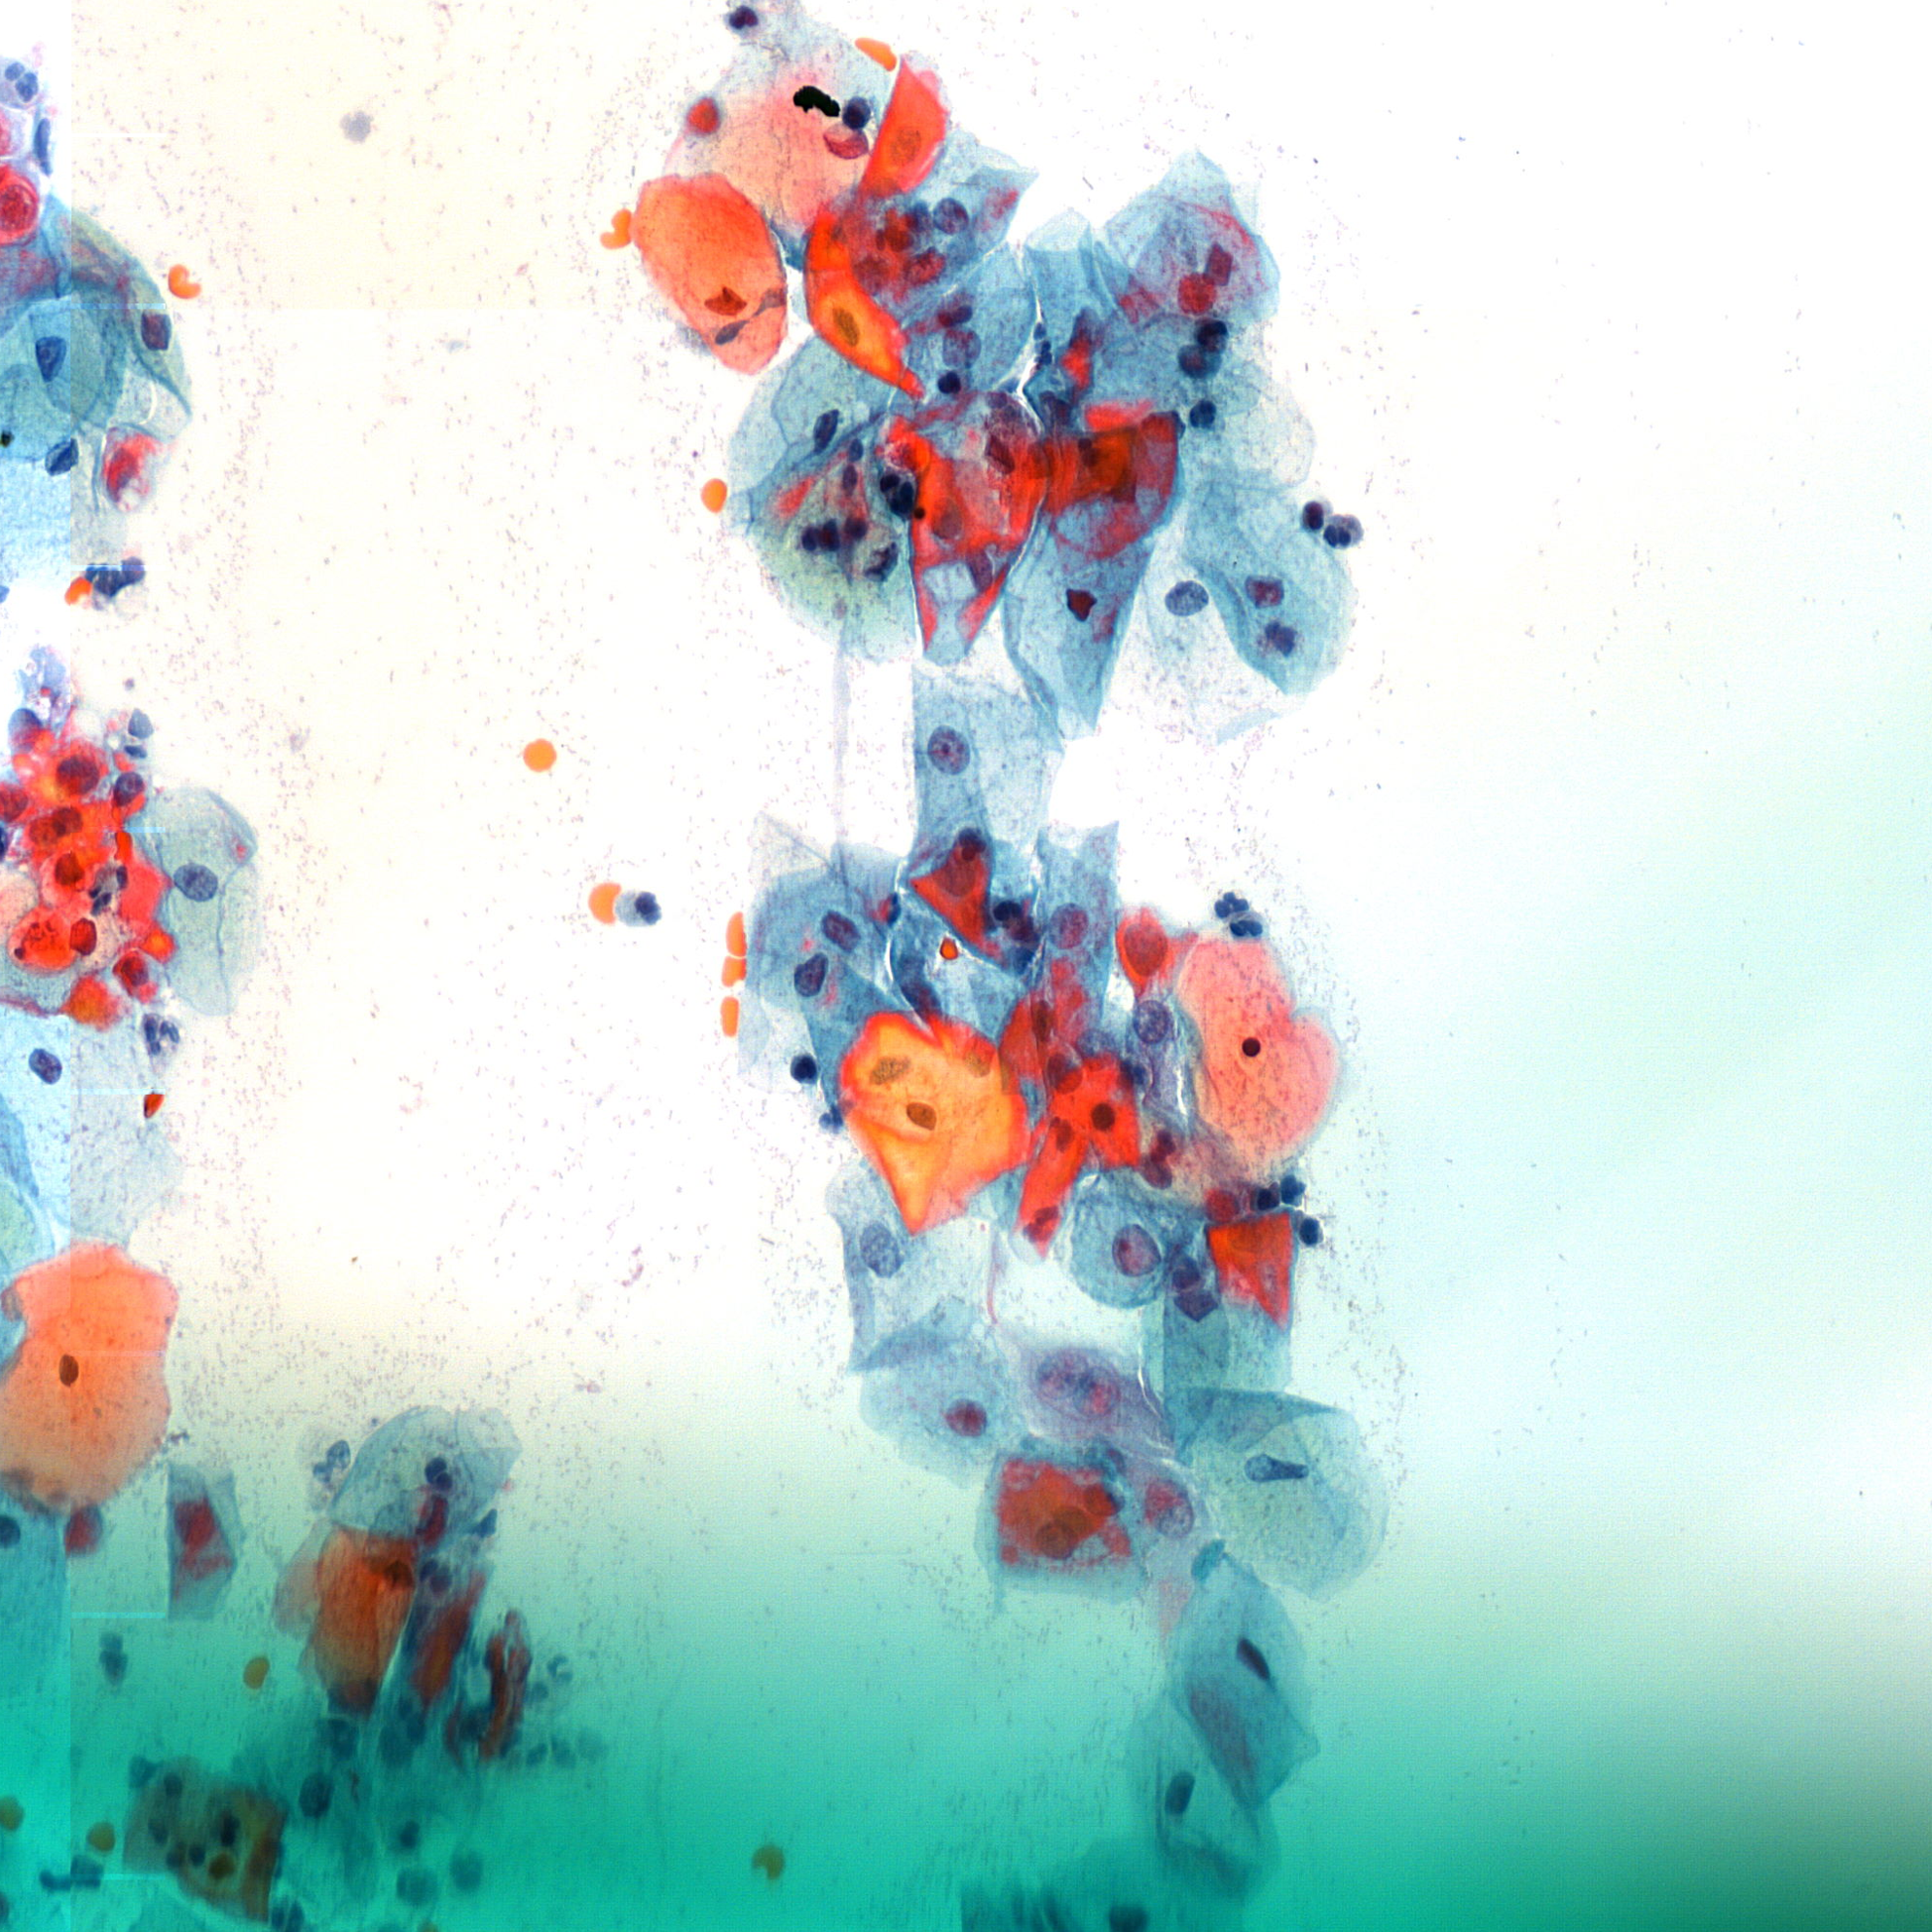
Conventional Pap smear, Papanicolaou stain, scanned with a 20x objective.
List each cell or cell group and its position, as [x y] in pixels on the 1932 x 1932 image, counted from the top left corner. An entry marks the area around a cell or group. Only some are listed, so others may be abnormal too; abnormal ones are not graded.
1. Epithelial cell abnormality: [823 896]
2. Epithelial cell abnormality: [1261 1039]
3. Epithelial cell abnormality: [984 1102]
4. Negative for intraepithelial lesion or malignancy (NILM): [104 1357]